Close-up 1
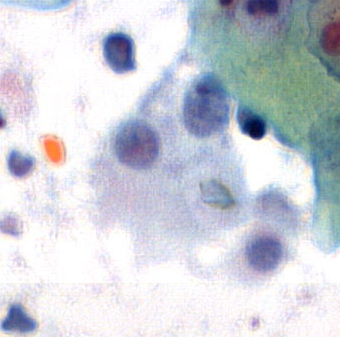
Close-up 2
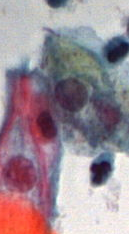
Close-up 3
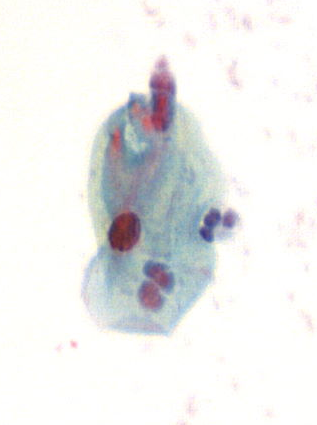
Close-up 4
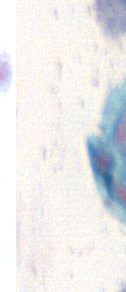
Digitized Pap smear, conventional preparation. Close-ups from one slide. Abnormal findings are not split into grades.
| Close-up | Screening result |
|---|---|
| 1 | unsuitable for assessment |
| 2 | normal cells (NILM) |
| 3 | normal cells (NILM) |
| 4 | unsuitable for assessment |